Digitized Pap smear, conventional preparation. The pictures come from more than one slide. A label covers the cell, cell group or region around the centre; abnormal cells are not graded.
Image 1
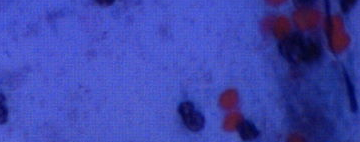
Read as unsuitable for assessment.
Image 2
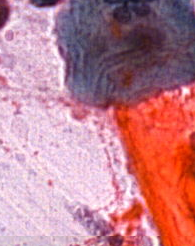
Classified as unsuitable for assessment.
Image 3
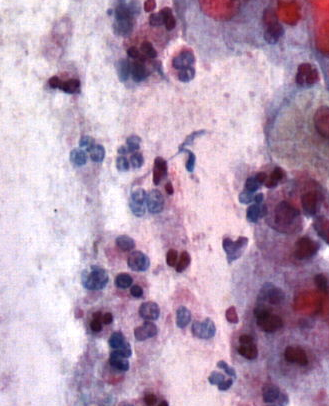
Seen here: unsuitable for assessment.
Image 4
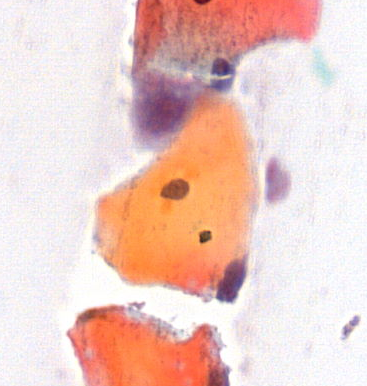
Seen here: no epithelial abnormality (NILM).
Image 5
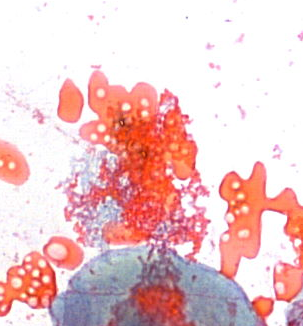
Unsuitable for assessment.
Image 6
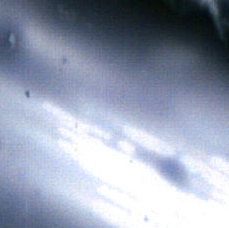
Seen here: unsuitable for assessment.